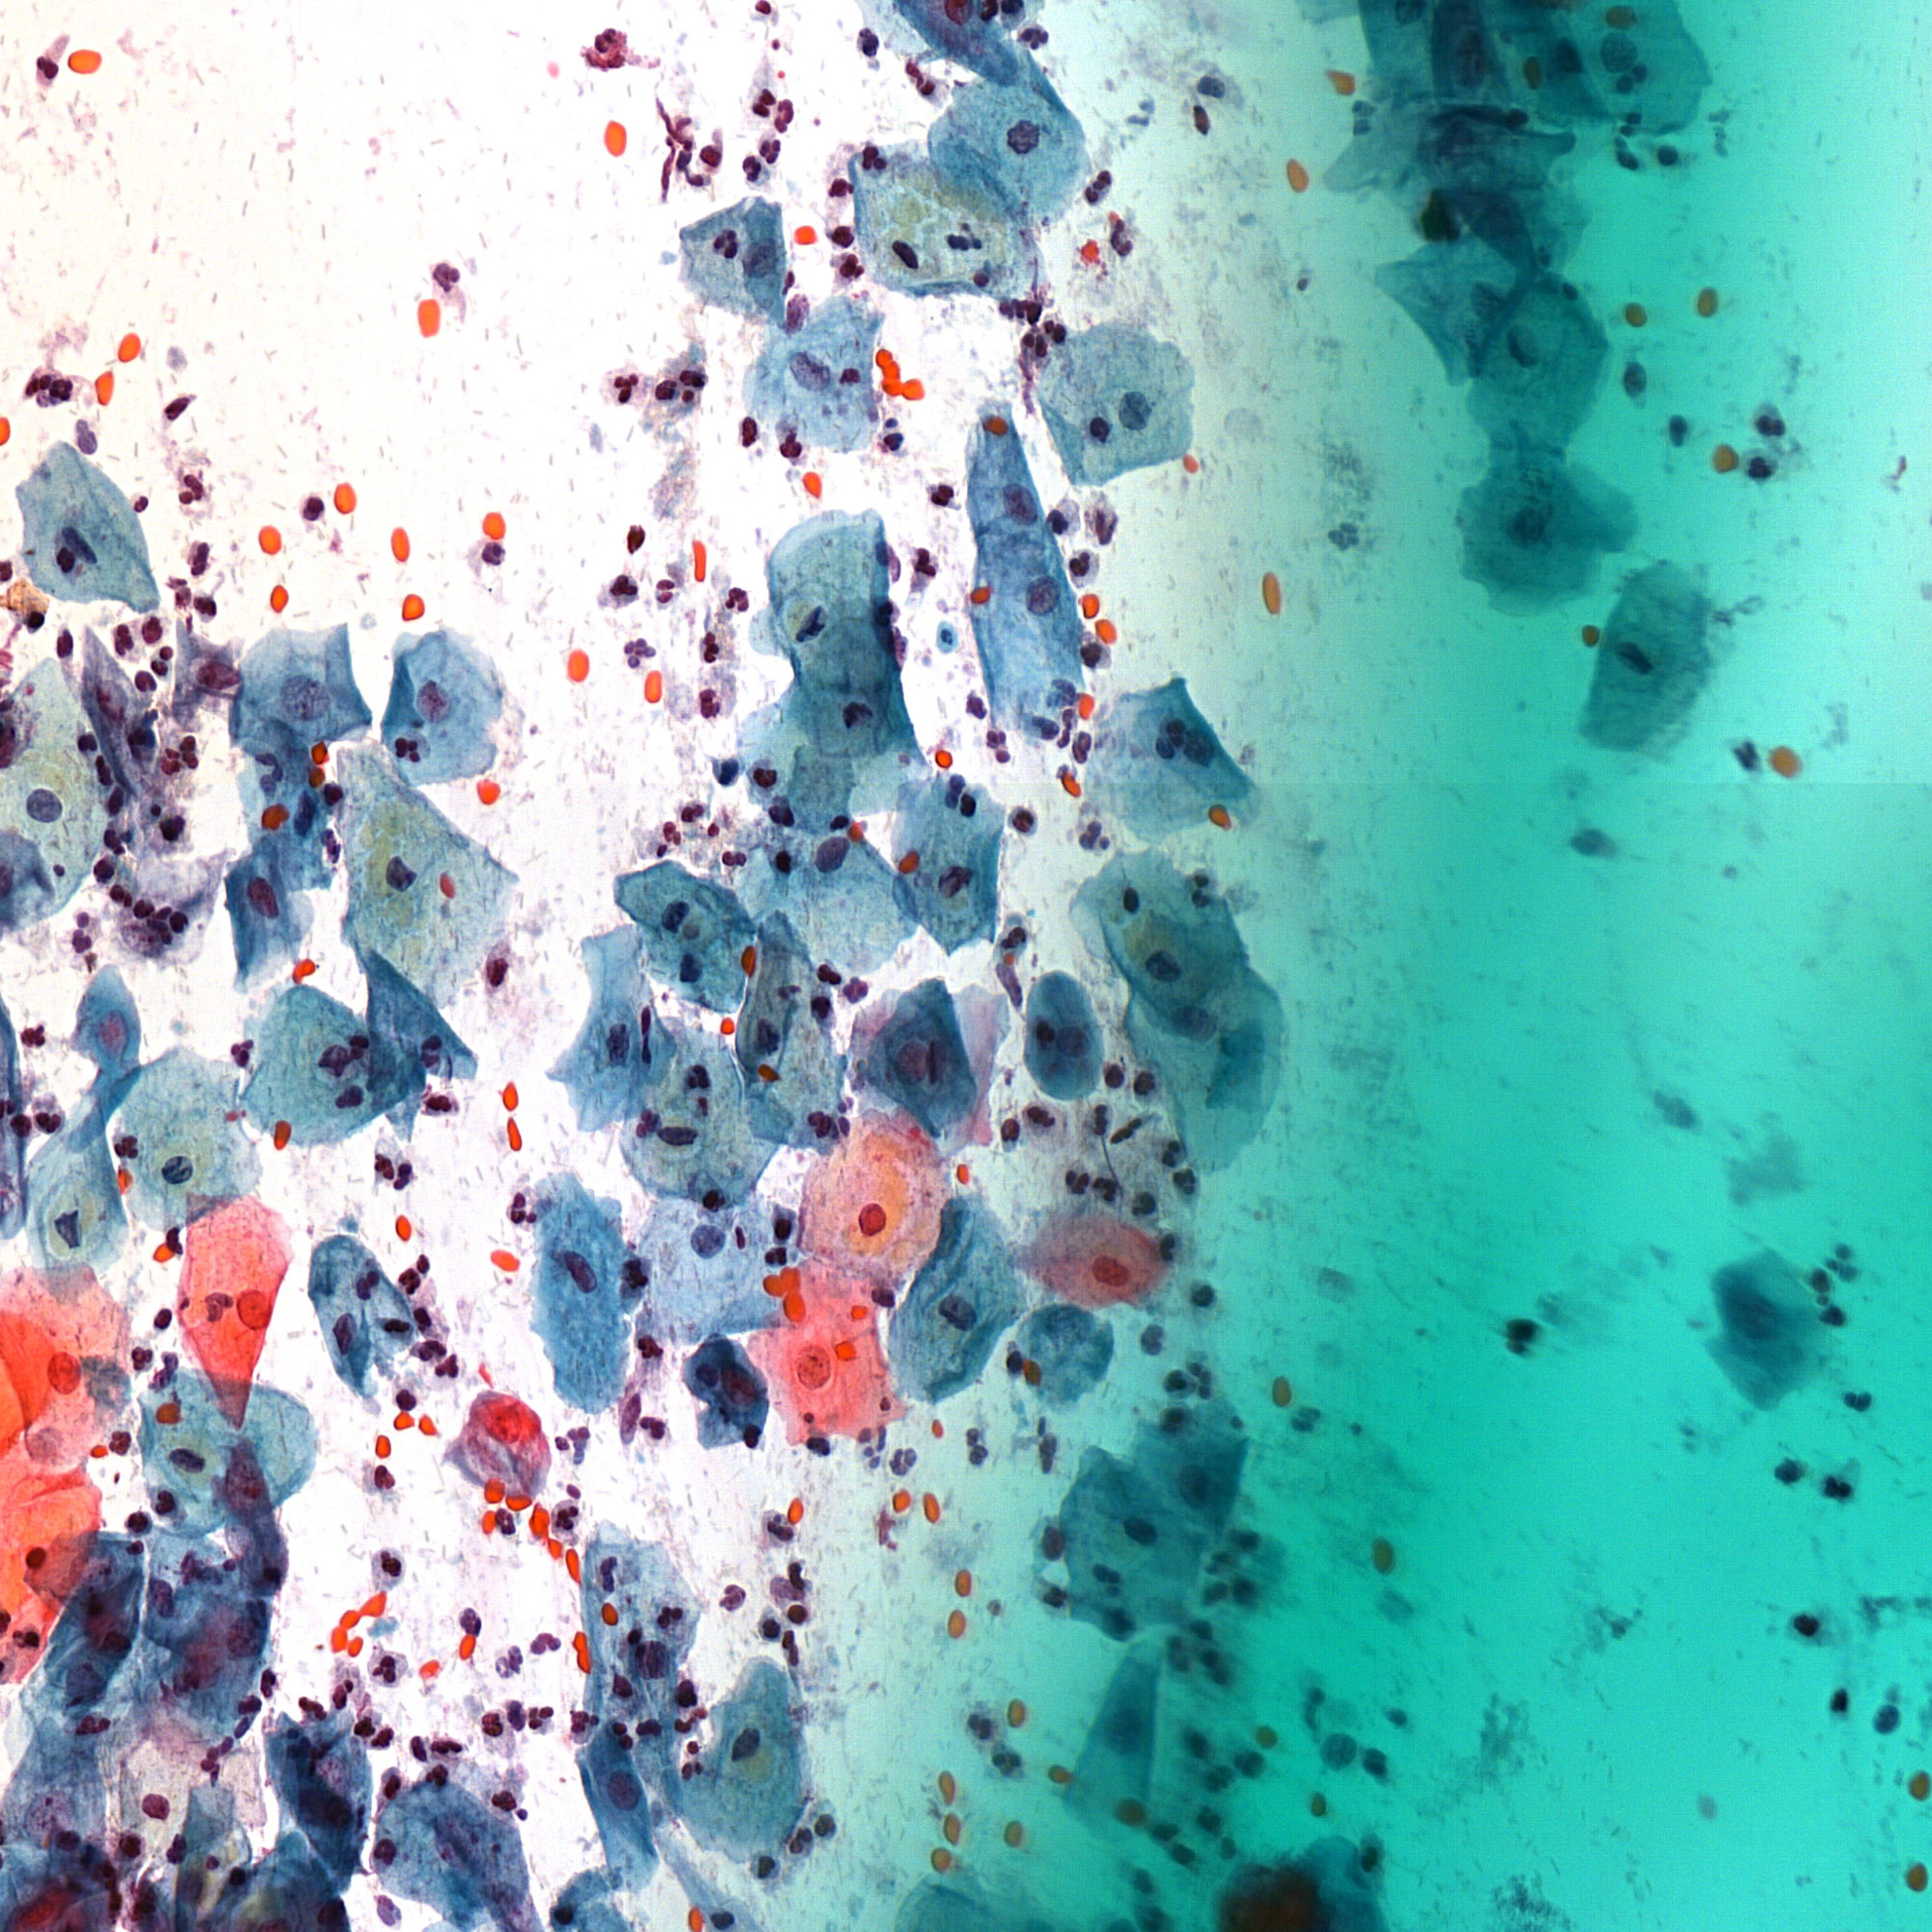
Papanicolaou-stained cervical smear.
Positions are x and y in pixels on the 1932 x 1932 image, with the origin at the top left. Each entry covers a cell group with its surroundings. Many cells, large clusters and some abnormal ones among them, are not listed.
Normal cells (NILM) at x=1114, y=402
Normal cells (NILM) at x=89, y=530
Normal cells (NILM) at x=1030, y=578
Normal cells (NILM) at x=1167, y=766
Normal cells (NILM) at x=929, y=1079
Normal cells (NILM) at x=370, y=1314
Normal cells (NILM) at x=229, y=1453
Epithelial cell abnormality at x=453, y=1838